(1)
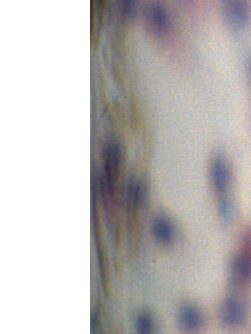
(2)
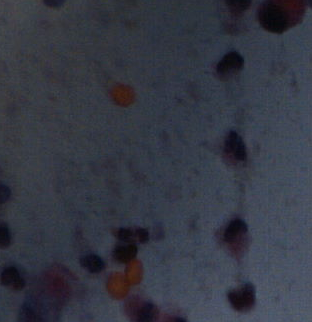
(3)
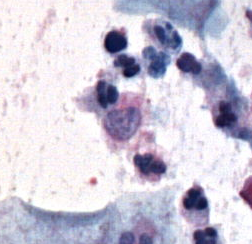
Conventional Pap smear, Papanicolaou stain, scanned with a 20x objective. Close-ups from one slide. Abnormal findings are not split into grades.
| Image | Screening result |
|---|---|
| 1 | not suitable for evaluation |
| 2 | not suitable for evaluation |
| 3 | not suitable for evaluation |